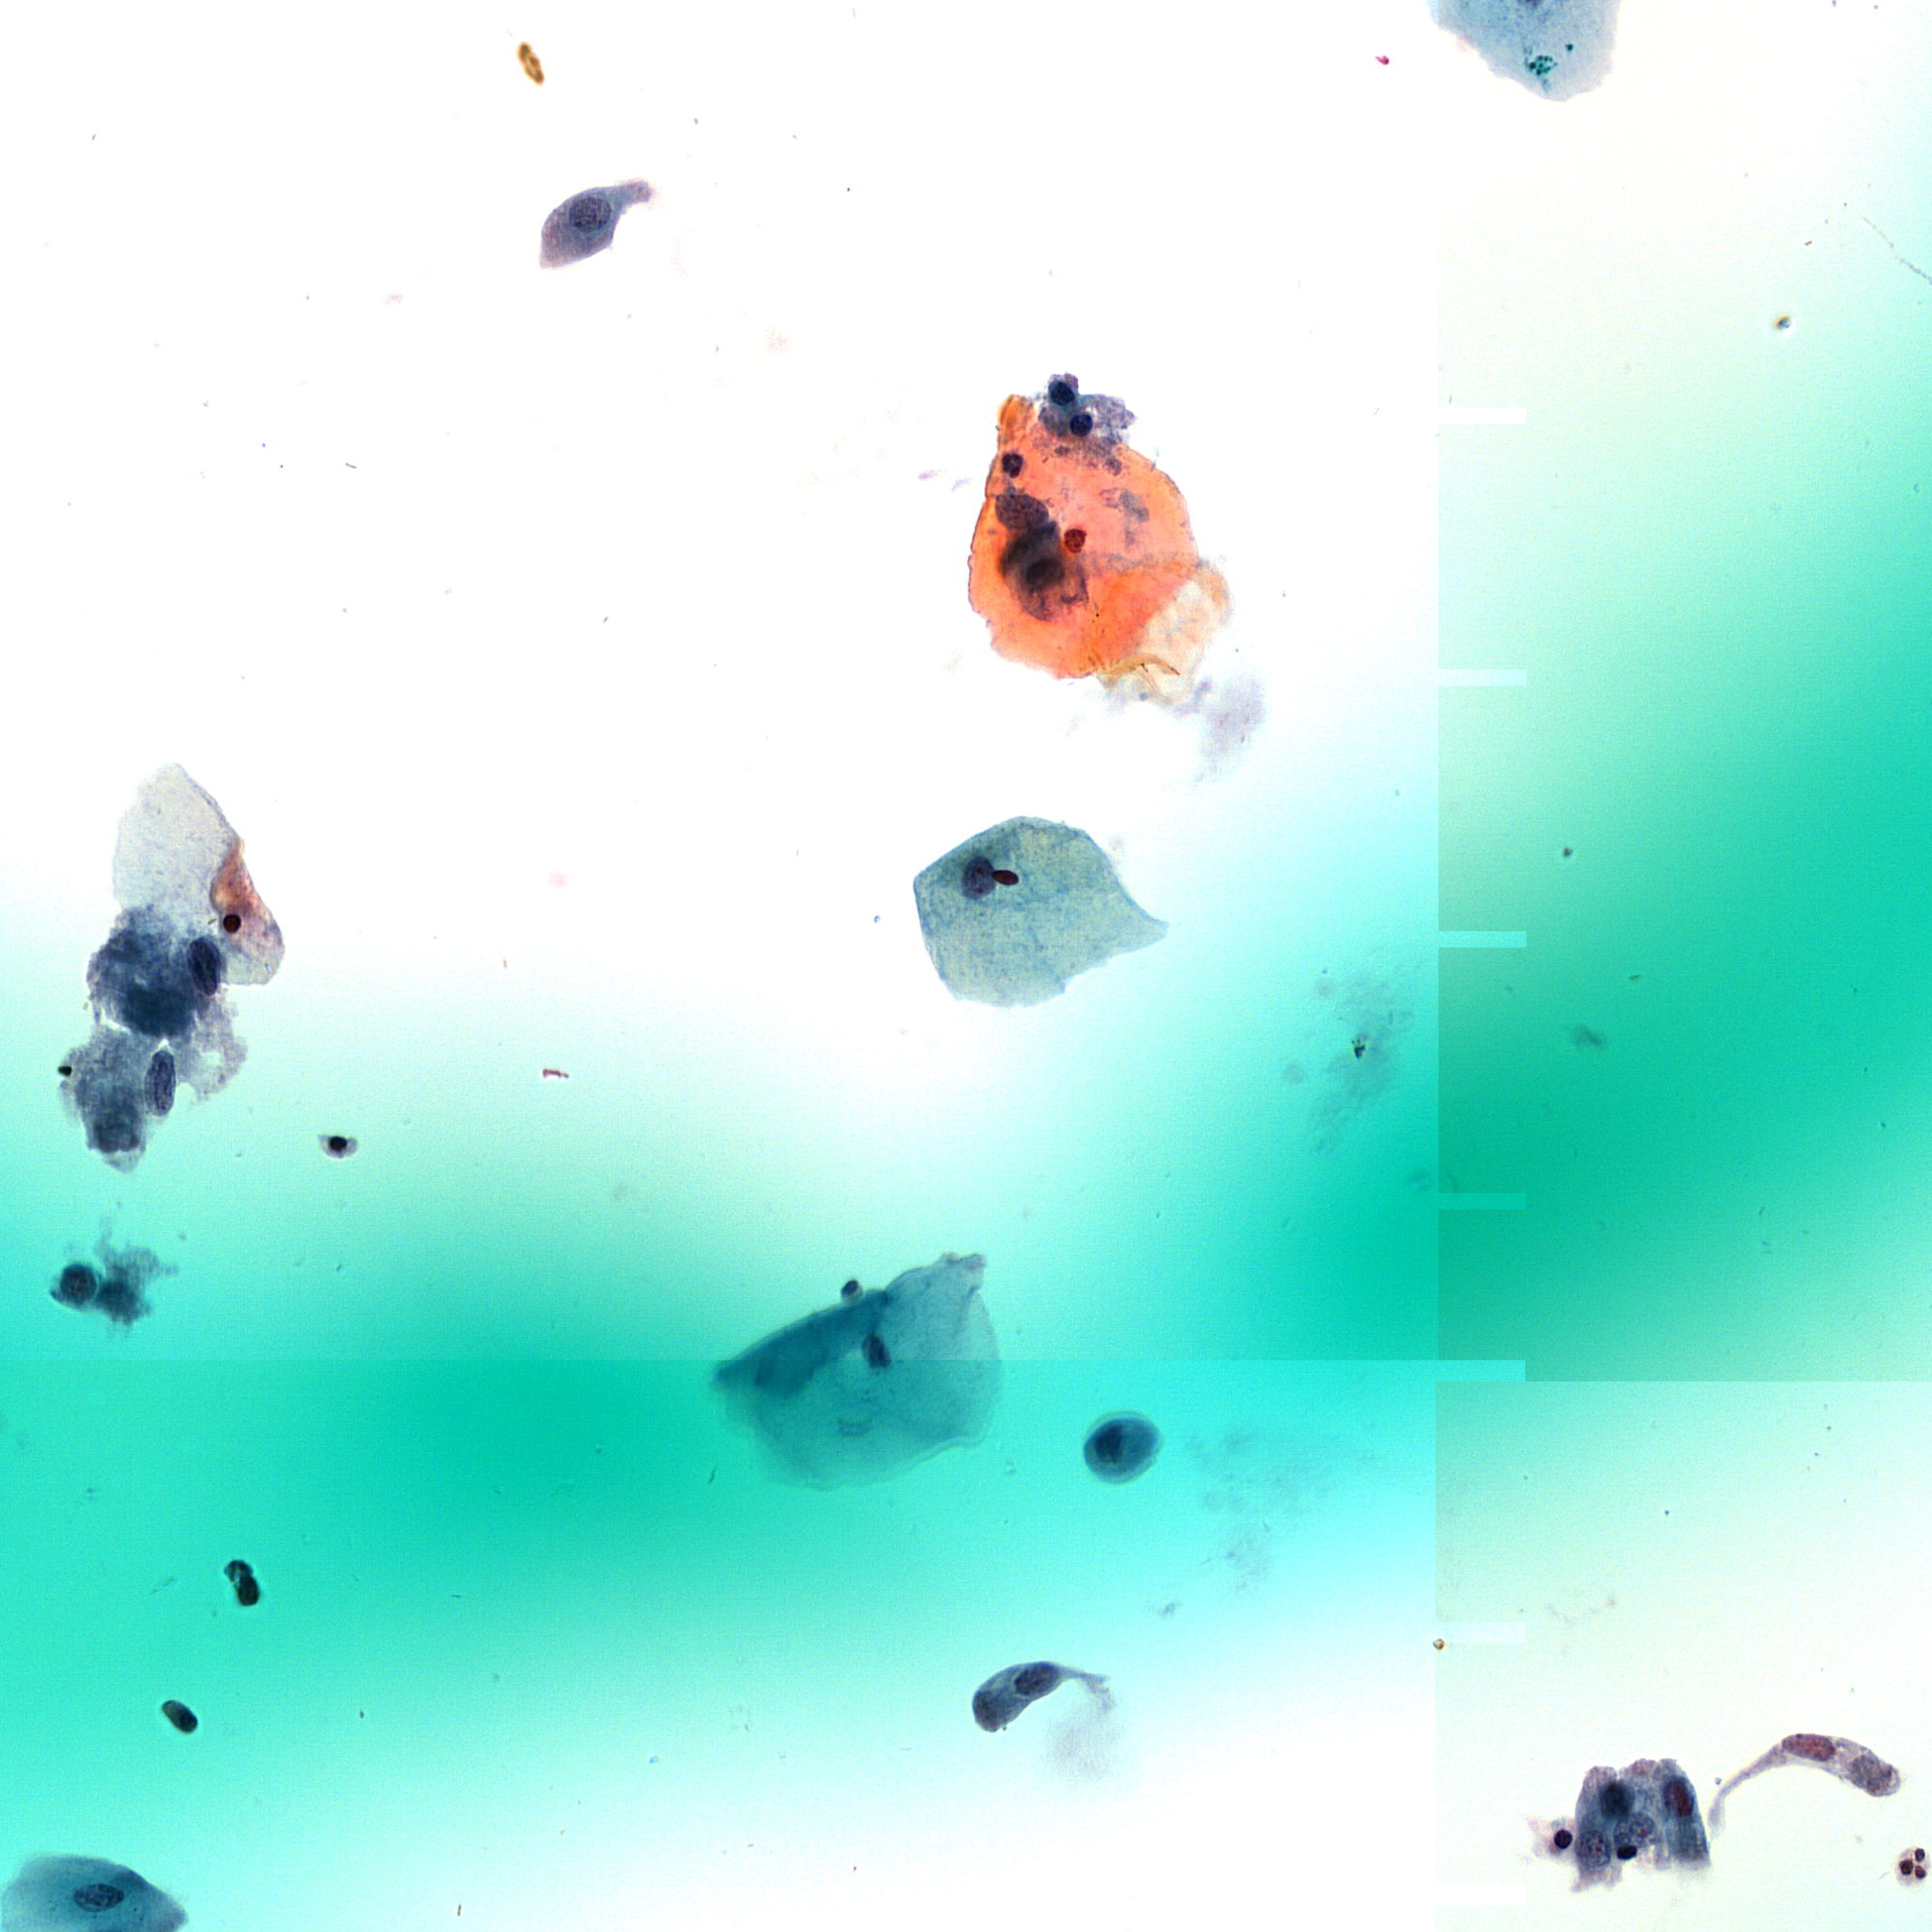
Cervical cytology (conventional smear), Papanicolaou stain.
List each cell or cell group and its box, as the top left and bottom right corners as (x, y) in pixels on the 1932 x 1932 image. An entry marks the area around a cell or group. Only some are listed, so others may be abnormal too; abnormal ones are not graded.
1. No epithelial abnormality (NILM): (819, 727), (1217, 1102)
2. No epithelial abnormality (NILM): (1480, 1683), (1776, 1932)